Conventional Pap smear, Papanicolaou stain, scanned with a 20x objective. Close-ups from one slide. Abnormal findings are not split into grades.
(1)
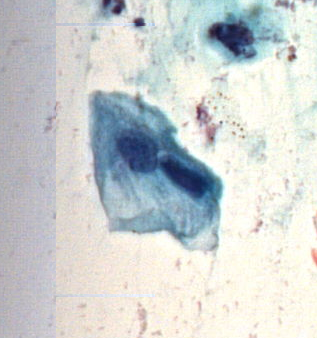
Abnormal epithelial cells.
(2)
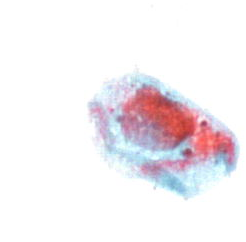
Abnormal epithelial cells.